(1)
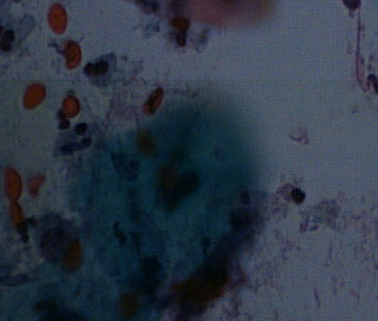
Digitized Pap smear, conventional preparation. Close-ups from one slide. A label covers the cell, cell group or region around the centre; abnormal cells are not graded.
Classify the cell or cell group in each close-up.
Read as not suitable for evaluation.
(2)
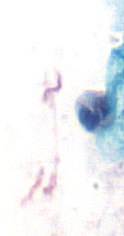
Read as not suitable for evaluation.
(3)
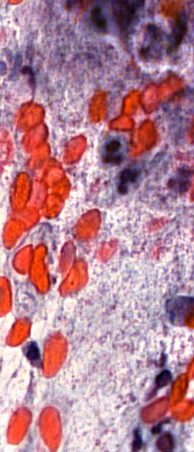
Seen here: not suitable for evaluation.
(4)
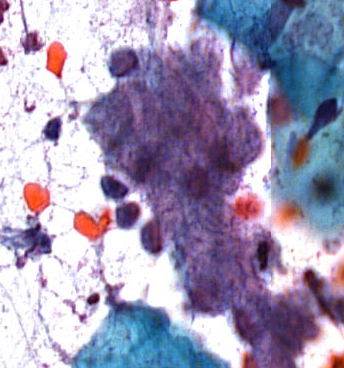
Not suitable for evaluation.
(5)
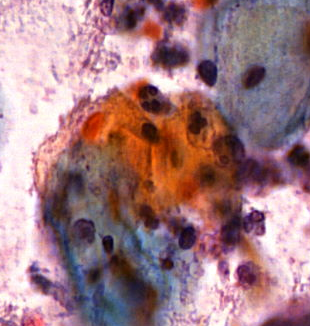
Classified as not suitable for evaluation.